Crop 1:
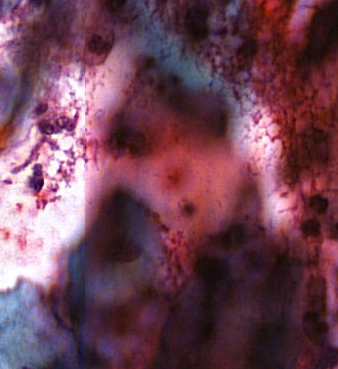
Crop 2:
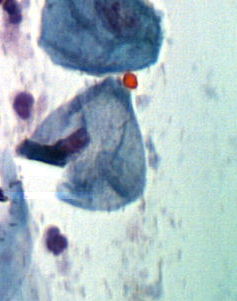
Digitized Pap smear, conventional preparation.
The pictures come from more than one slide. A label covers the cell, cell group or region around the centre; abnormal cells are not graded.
Crop 1: not interpretable
Crop 2: negative for intraepithelial lesion or malignancy (NILM)